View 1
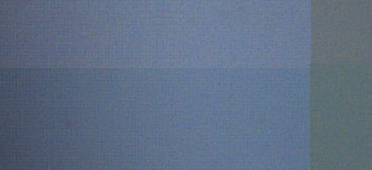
Papanicolaou-stained cervical smear.
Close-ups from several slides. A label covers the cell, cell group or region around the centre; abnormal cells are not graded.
{"screening_result": "not interpretable"}
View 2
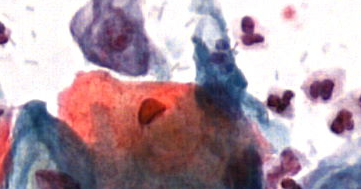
{"screening_result": "normal cells (NILM)"}
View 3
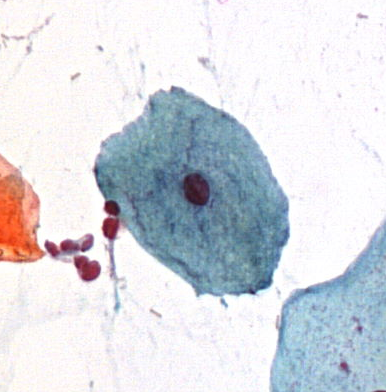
{"screening_result": "normal cells (NILM)"}